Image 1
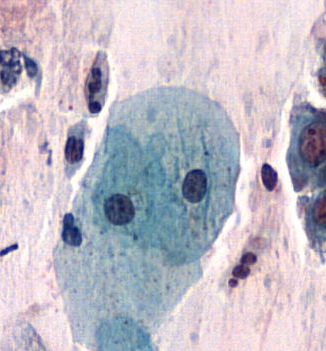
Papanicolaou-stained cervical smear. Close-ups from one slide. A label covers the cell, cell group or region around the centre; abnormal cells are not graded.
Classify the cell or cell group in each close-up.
Classified as normal cells (NILM).
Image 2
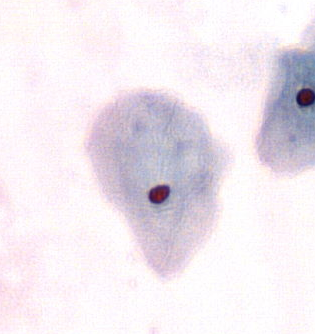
Interpretation: normal cells (NILM).
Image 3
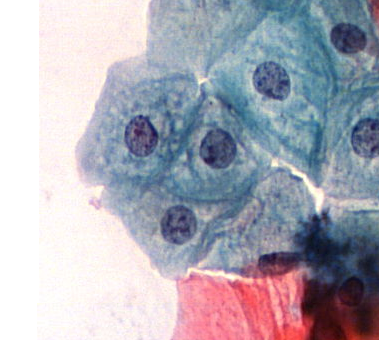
Seen here: normal cells (NILM).
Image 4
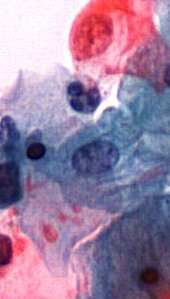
Interpretation: abnormal epithelial cells.